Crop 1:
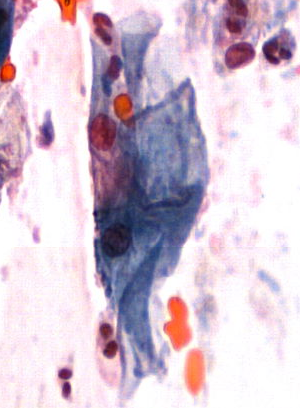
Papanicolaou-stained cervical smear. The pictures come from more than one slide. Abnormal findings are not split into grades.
Read as unsuitable for assessment.
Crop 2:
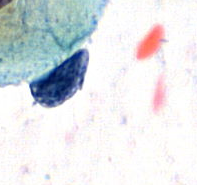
Interpretation: unsuitable for assessment.
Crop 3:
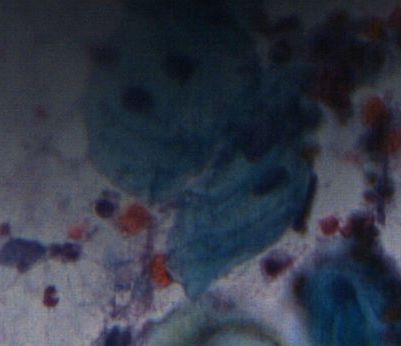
Unsuitable for assessment.
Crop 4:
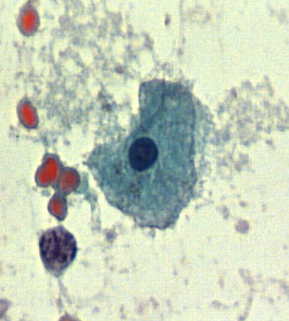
No epithelial abnormality (NILM).
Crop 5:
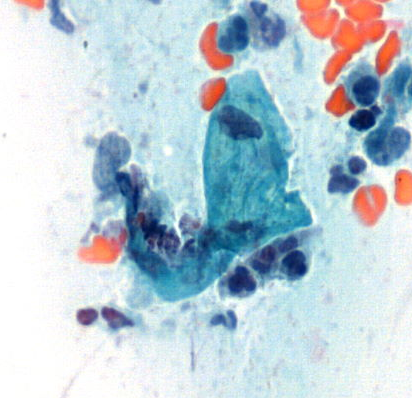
Abnormal epithelial cells.